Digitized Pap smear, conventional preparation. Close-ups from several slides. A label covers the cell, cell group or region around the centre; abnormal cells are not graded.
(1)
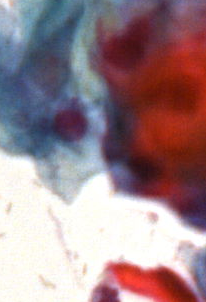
Classified as unsuitable for assessment.
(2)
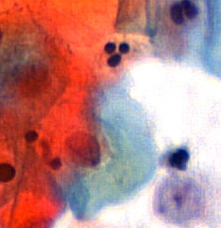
Classified as unsuitable for assessment.
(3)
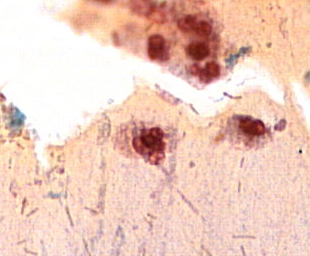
Interpretation: unsuitable for assessment.
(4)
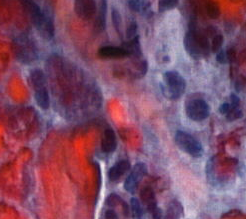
Read as abnormal cells (epithelial cell abnormality).